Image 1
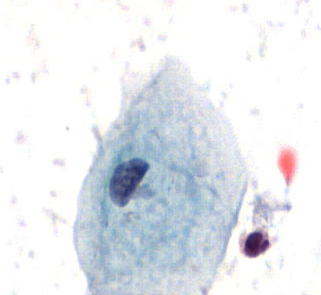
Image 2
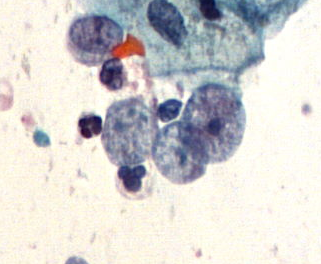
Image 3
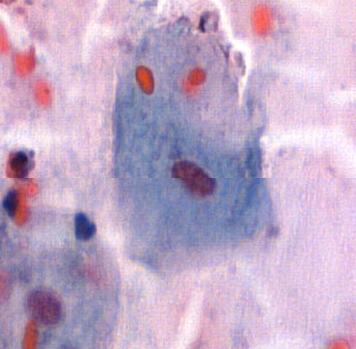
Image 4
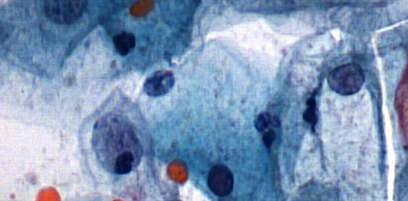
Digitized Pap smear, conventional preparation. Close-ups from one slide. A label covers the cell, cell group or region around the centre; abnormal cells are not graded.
Image 1: abnormal epithelial cells
Image 2: abnormal epithelial cells
Image 3: negative for intraepithelial lesion or malignancy (NILM)
Image 4: abnormal epithelial cells